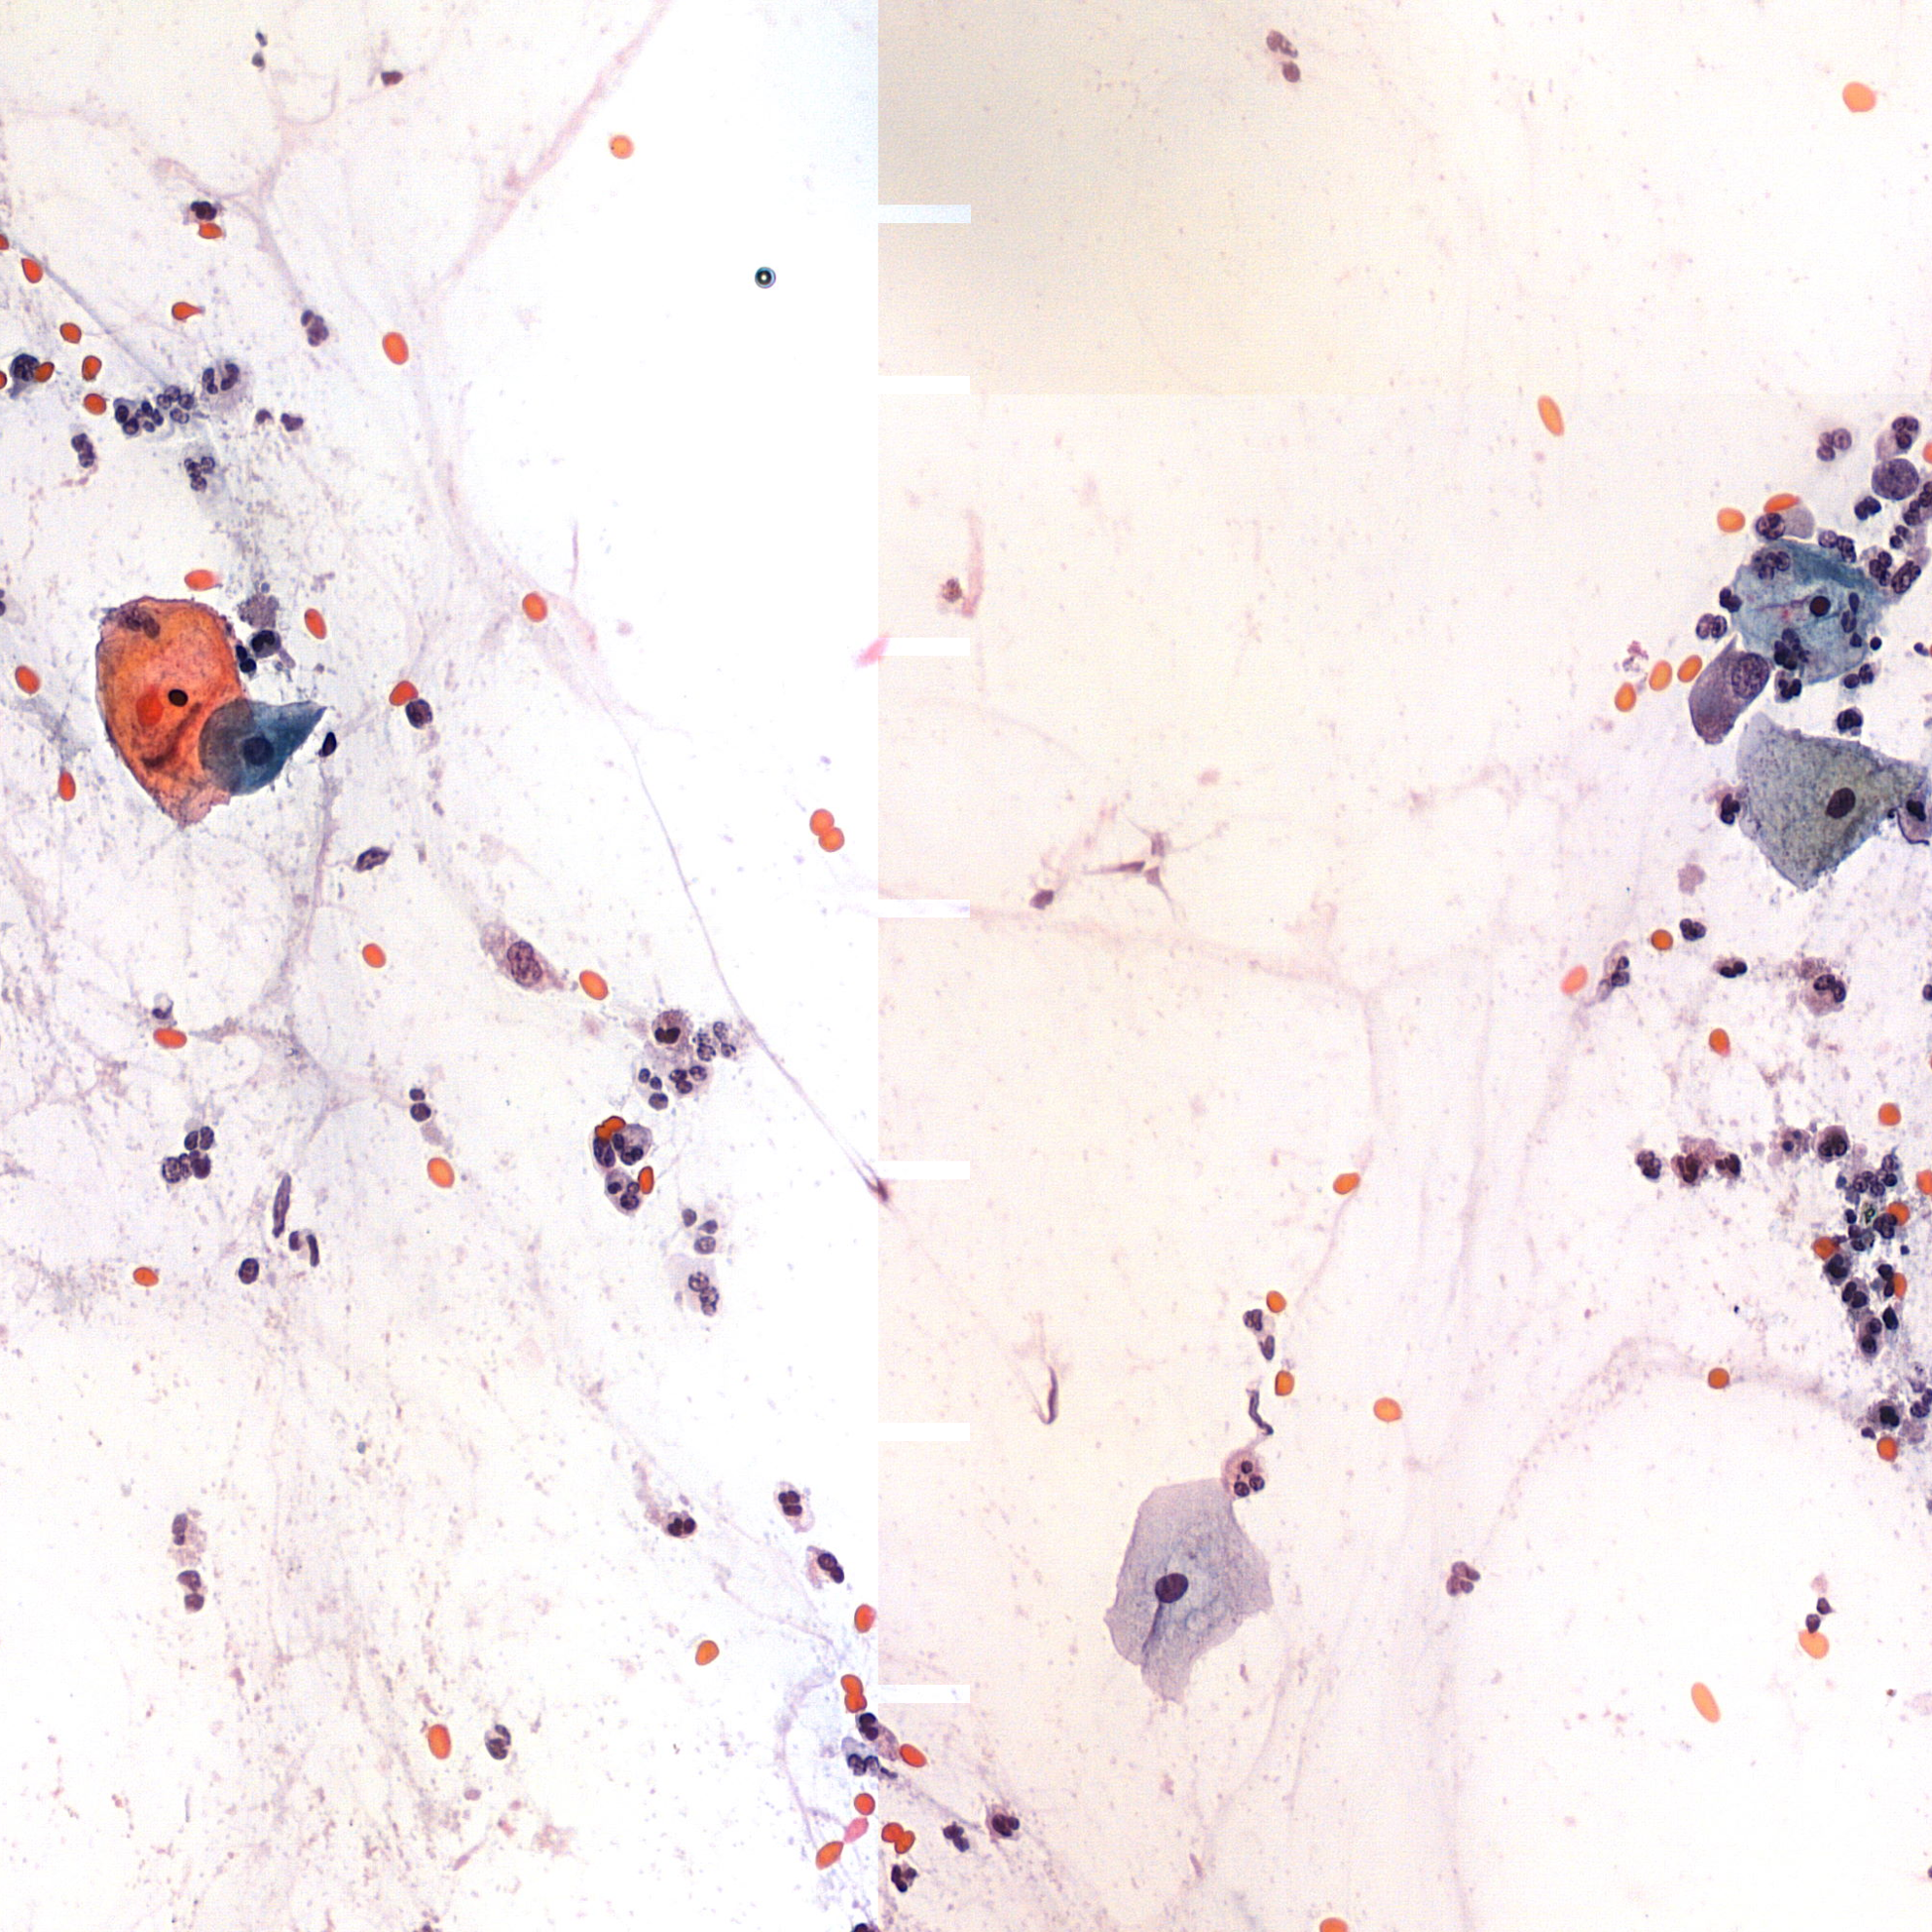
Conventional Pap smear, Papanicolaou stain, scanned with a 20x objective.
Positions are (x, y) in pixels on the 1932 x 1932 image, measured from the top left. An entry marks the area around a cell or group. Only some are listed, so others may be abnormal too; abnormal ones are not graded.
- (185, 706): normal, NILM
- (1188, 1542): normal, NILM